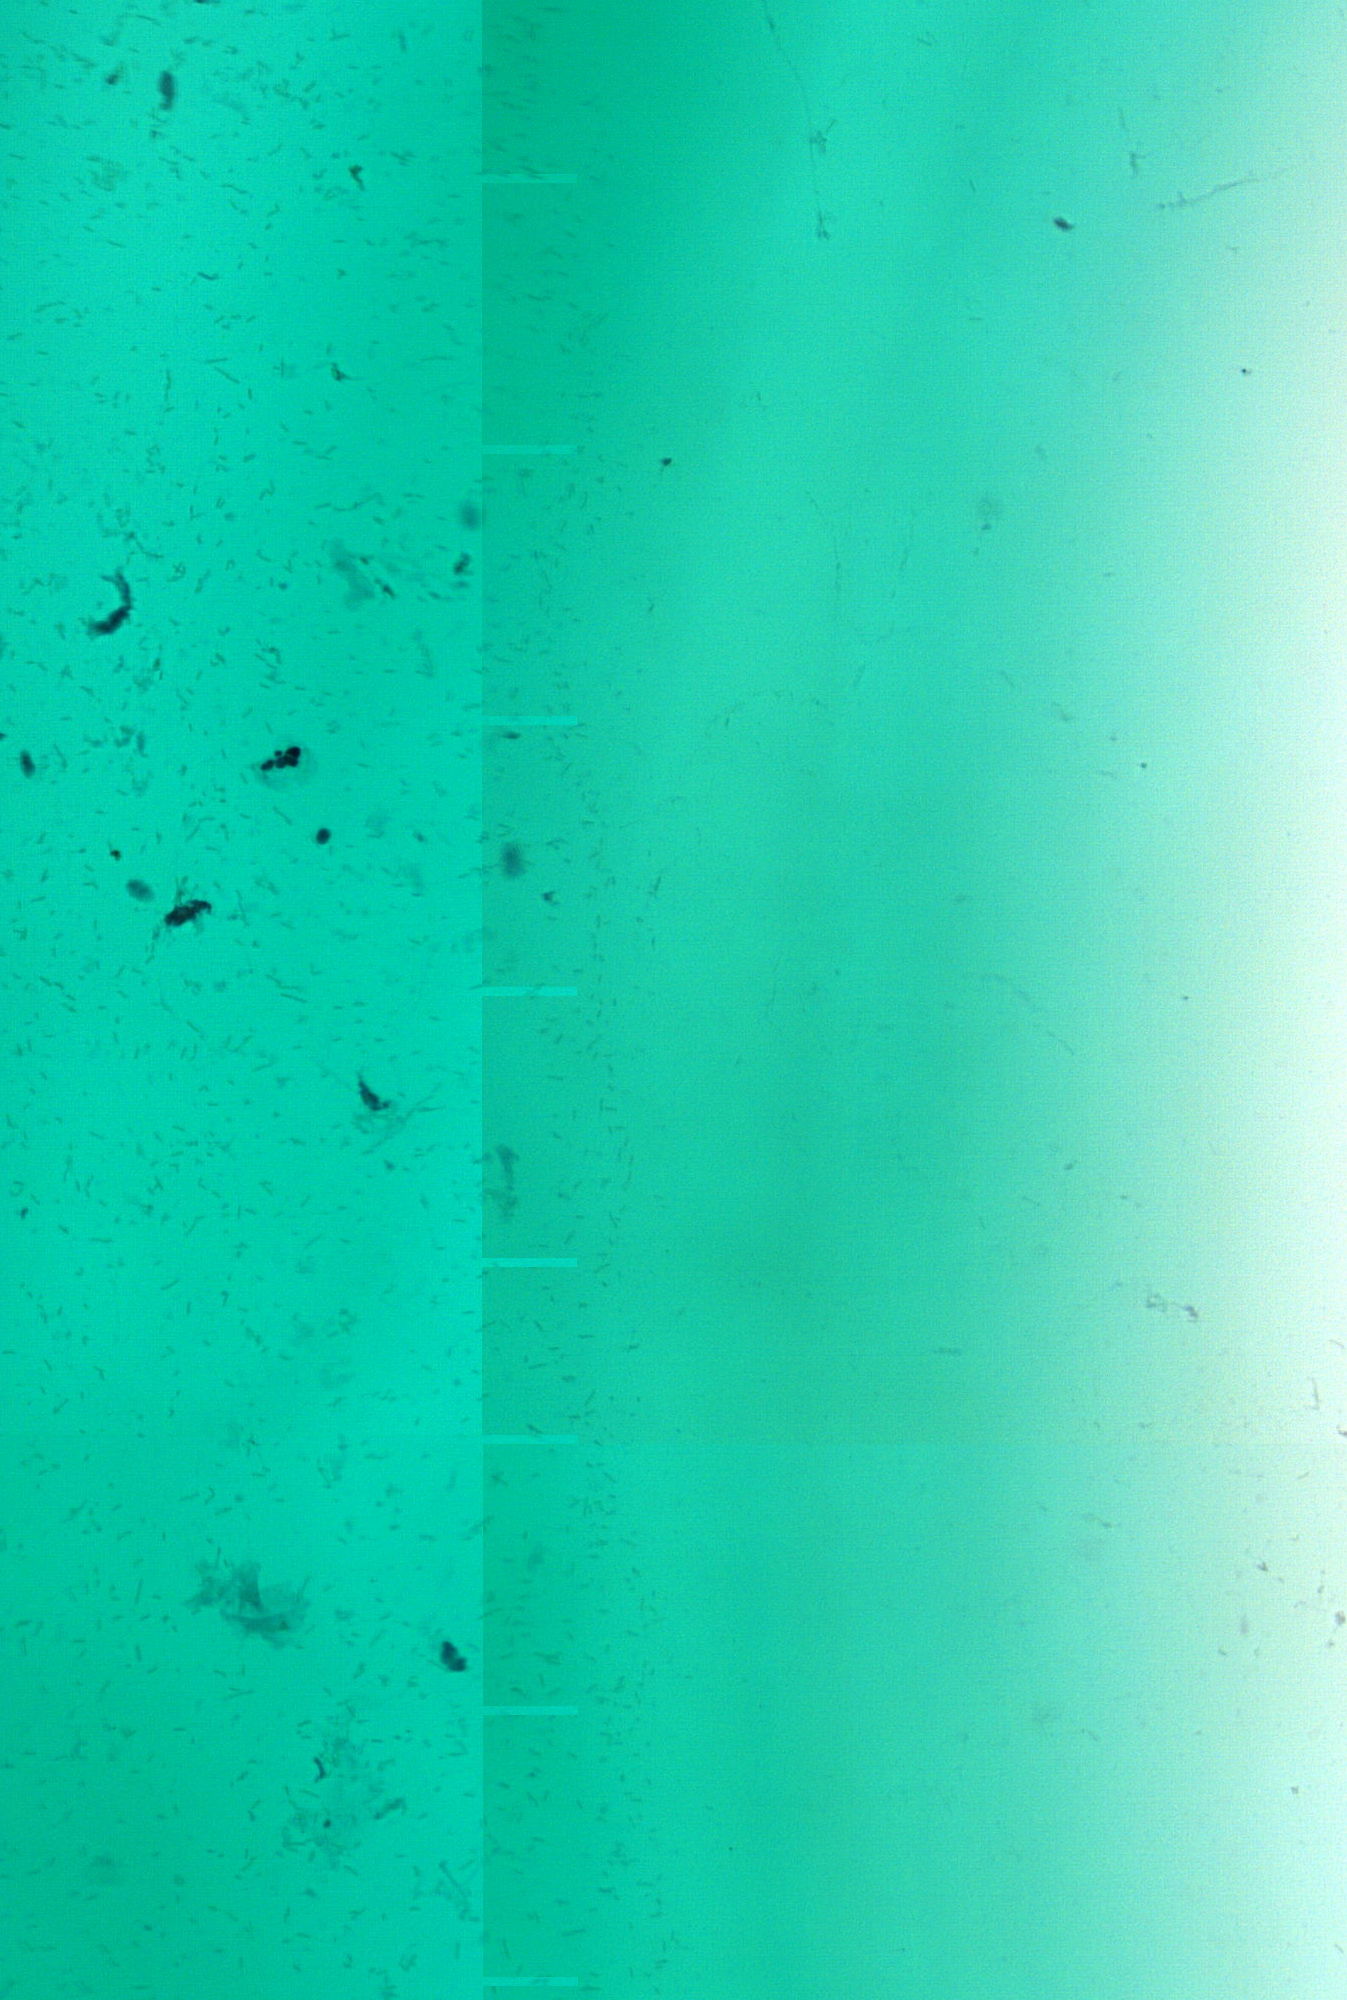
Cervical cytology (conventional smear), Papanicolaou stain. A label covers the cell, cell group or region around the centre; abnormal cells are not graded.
Read as not suitable for evaluation.